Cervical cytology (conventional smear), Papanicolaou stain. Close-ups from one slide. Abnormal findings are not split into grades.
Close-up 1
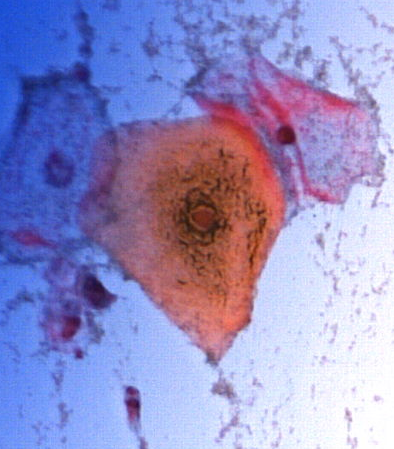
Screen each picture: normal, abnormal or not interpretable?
Classified as no epithelial abnormality (NILM).
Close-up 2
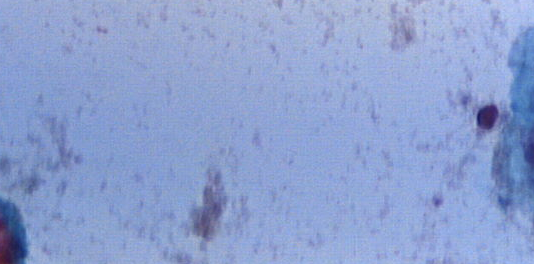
Seen here: unsuitable for assessment.
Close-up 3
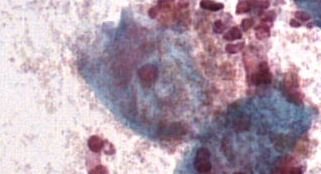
Read as no epithelial abnormality (NILM).
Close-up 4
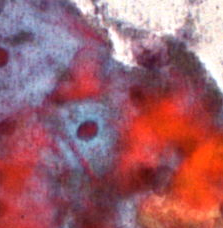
Seen here: unsuitable for assessment.
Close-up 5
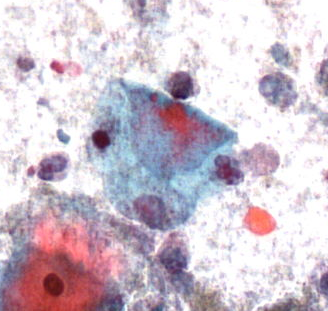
Classified as no epithelial abnormality (NILM).
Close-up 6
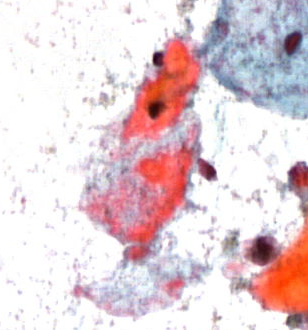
Seen here: unsuitable for assessment.
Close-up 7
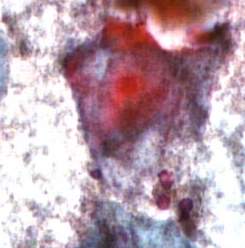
Interpretation: unsuitable for assessment.
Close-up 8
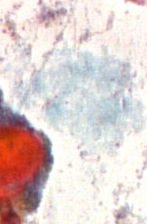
Unsuitable for assessment.